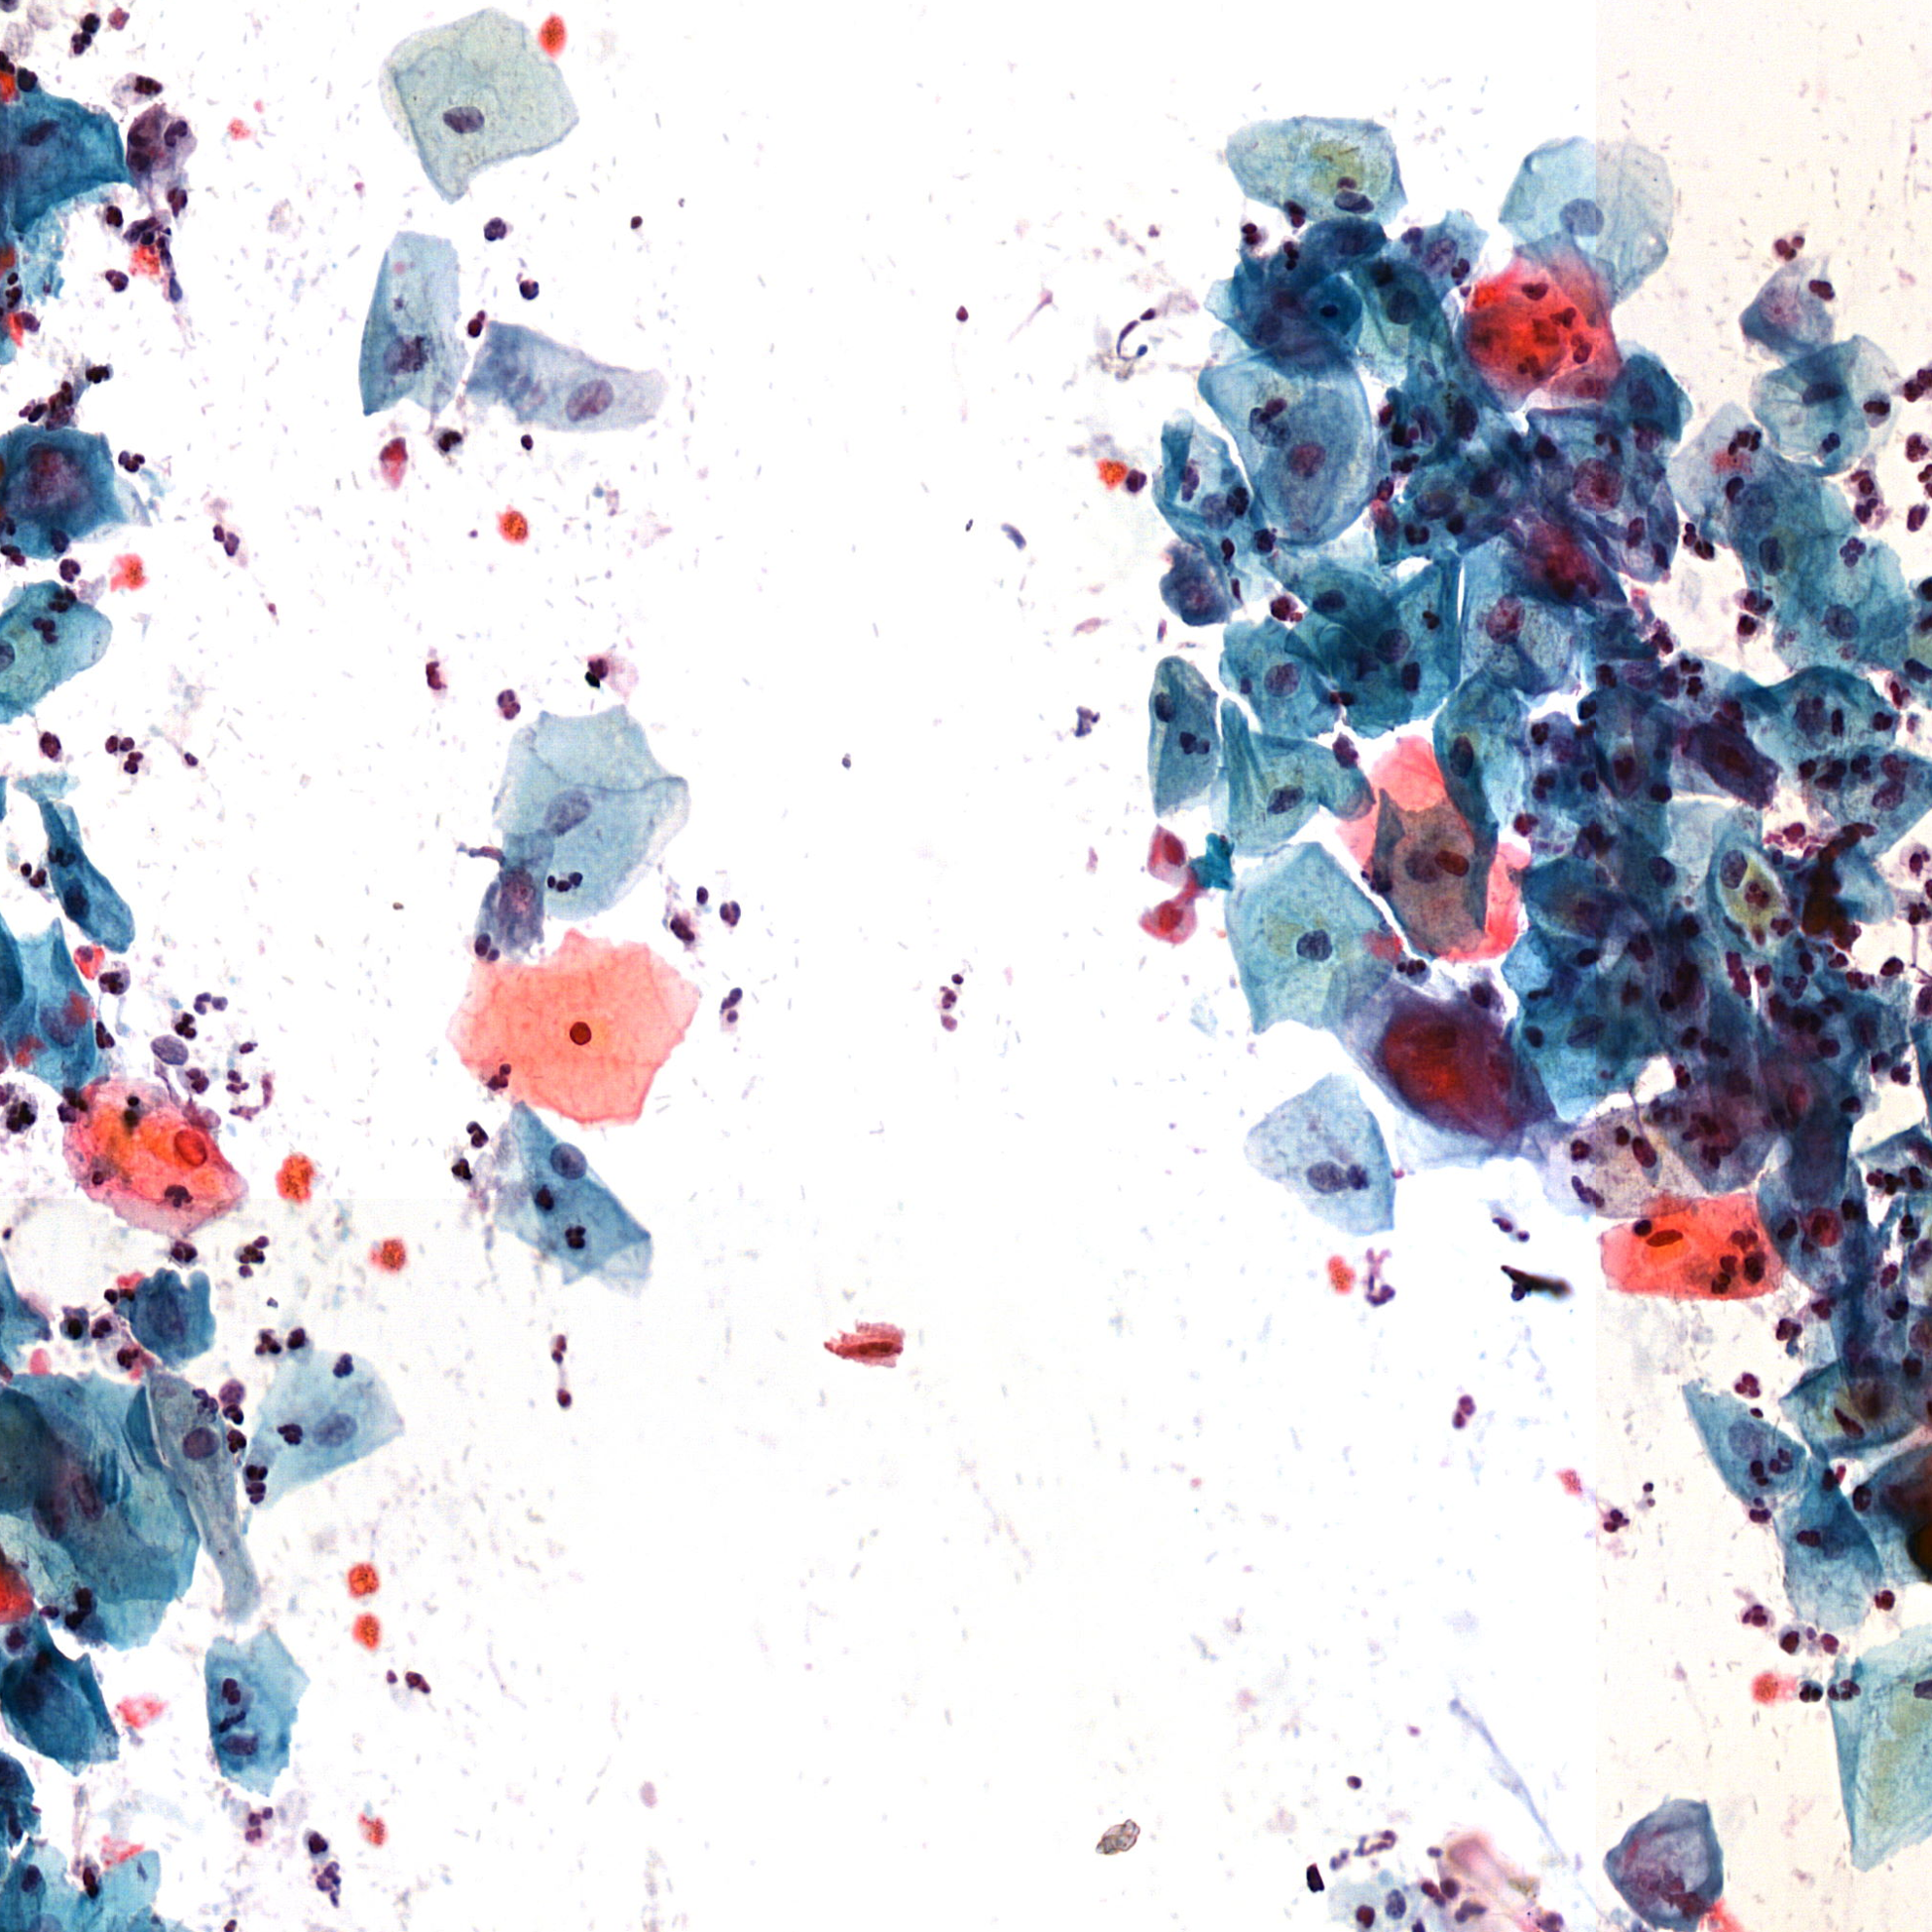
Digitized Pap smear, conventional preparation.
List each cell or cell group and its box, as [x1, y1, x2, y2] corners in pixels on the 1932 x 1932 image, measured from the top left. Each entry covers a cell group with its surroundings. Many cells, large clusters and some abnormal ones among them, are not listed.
Epithelial cell abnormality: [1083, 450, 1332, 695]
Normal, NILM: [1416, 48, 1762, 415]; [1798, 666, 1932, 916]; [23, 1074, 249, 1288]; [408, 1028, 745, 1376]; [171, 1265, 489, 1574]
Unsuitable for assessment: [1521, 1714, 1815, 1932]